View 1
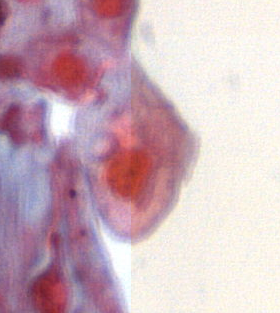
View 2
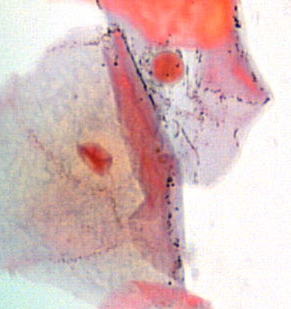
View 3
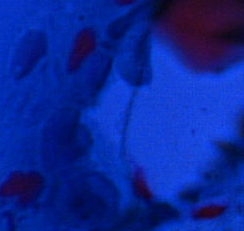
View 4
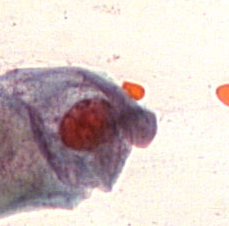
Conventional Pap smear, Papanicolaou stain, scanned with a 20x objective.
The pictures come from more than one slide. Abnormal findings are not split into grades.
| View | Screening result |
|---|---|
| 1 | epithelial cell abnormality |
| 2 | not suitable for evaluation |
| 3 | not suitable for evaluation |
| 4 | epithelial cell abnormality |